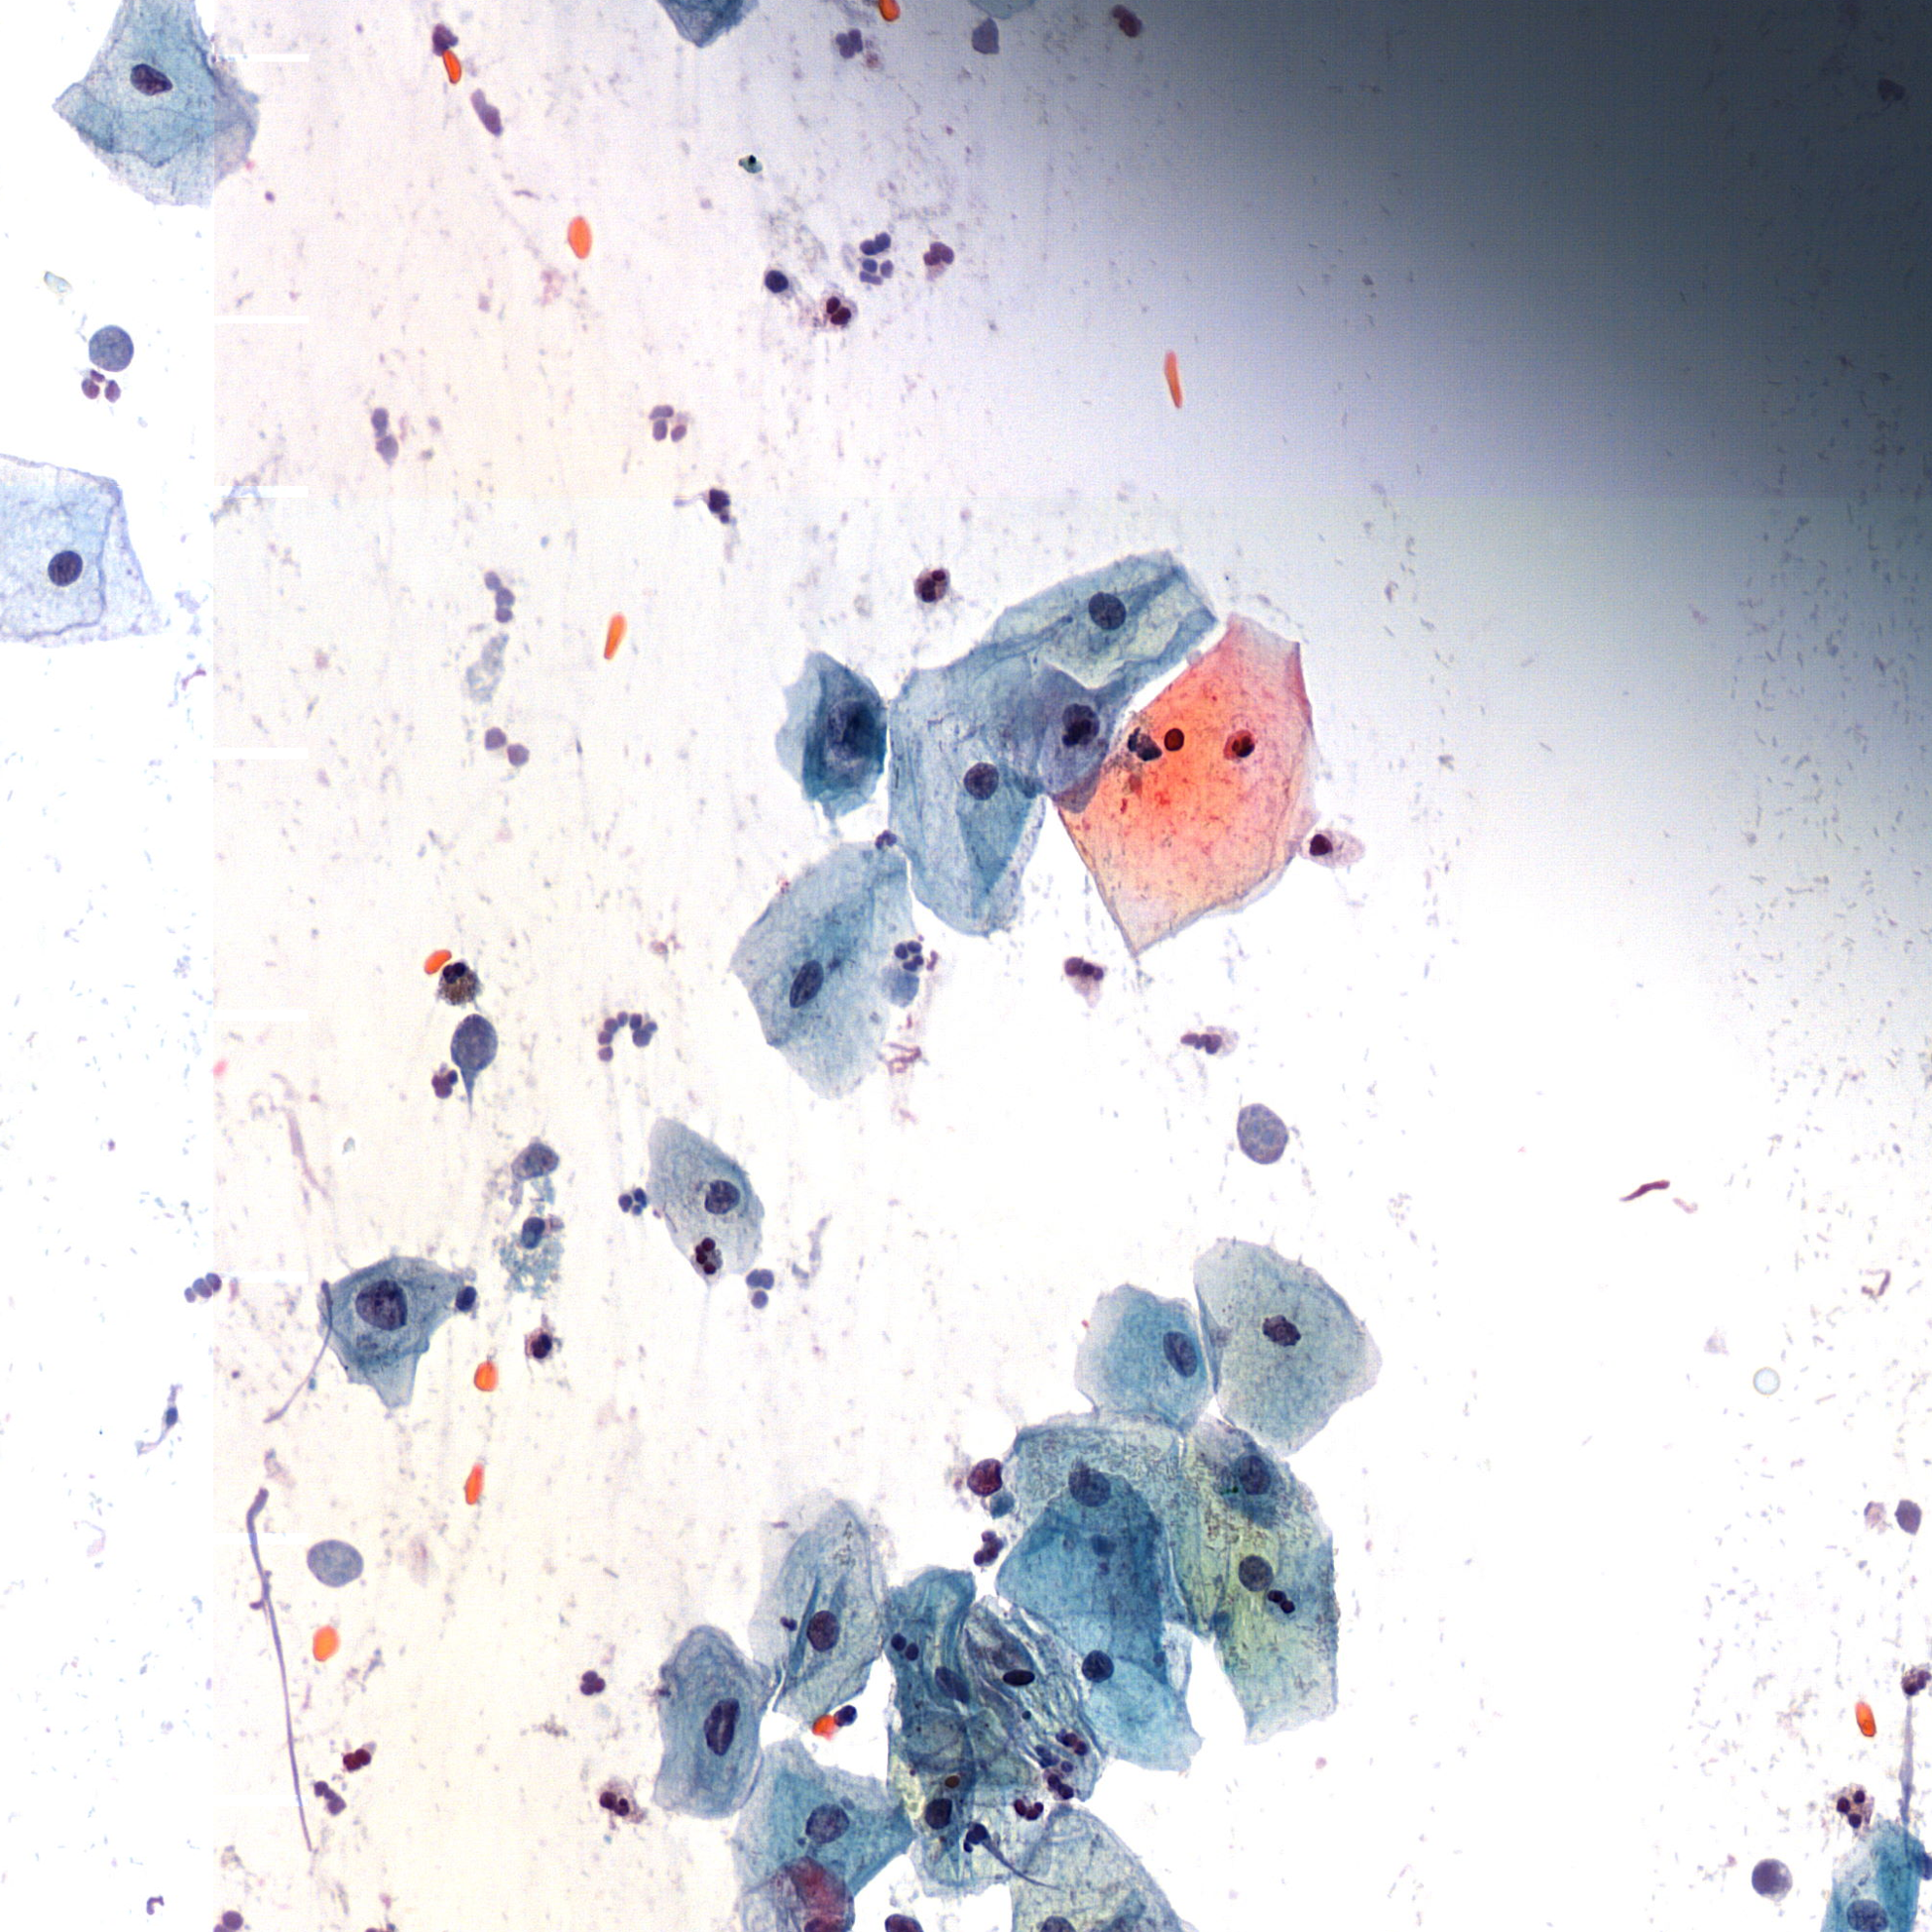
Cervical cytology (conventional smear), Papanicolaou stain.
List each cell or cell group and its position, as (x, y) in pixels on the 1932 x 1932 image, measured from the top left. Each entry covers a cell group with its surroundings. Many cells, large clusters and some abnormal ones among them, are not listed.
- (168, 124): normal cells (NILM)
- (701, 1177): normal cells (NILM)
- (385, 1324): abnormal cells (epithelial cell abnormality)
- (1257, 1486): normal cells (NILM)
- (1280, 1630): normal cells (NILM)